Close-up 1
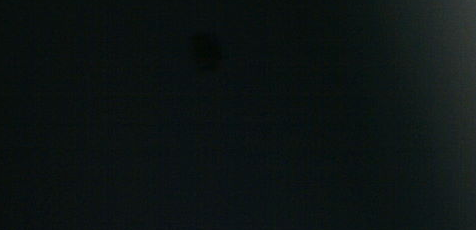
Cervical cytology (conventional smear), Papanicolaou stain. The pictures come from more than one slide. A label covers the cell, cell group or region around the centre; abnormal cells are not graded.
Screening result: not interpretable
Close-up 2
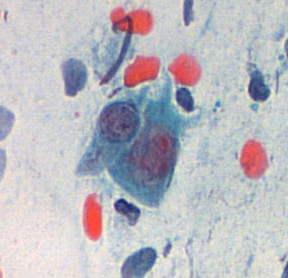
Screening result: negative for intraepithelial lesion or malignancy (NILM)
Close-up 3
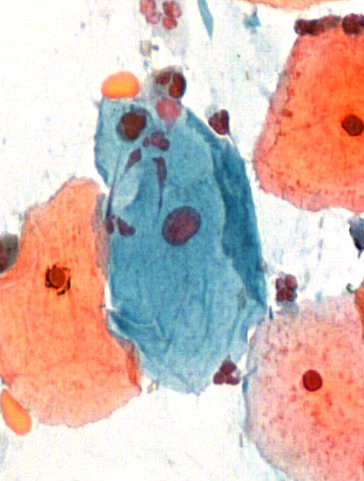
Screening result: negative for intraepithelial lesion or malignancy (NILM)
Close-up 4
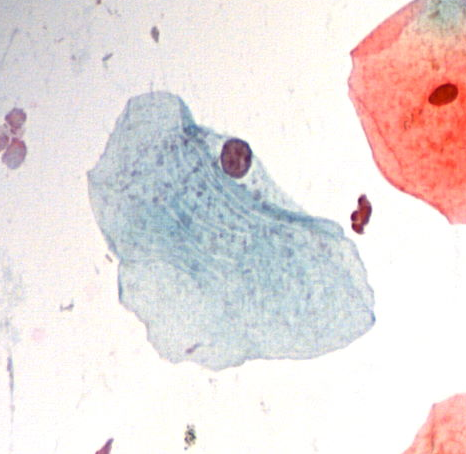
Screening result: negative for intraepithelial lesion or malignancy (NILM)
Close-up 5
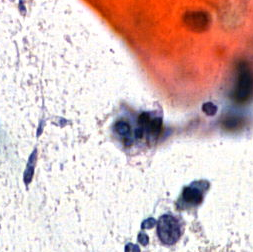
Screening result: not interpretable
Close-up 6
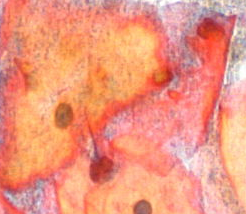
Screening result: negative for intraepithelial lesion or malignancy (NILM)